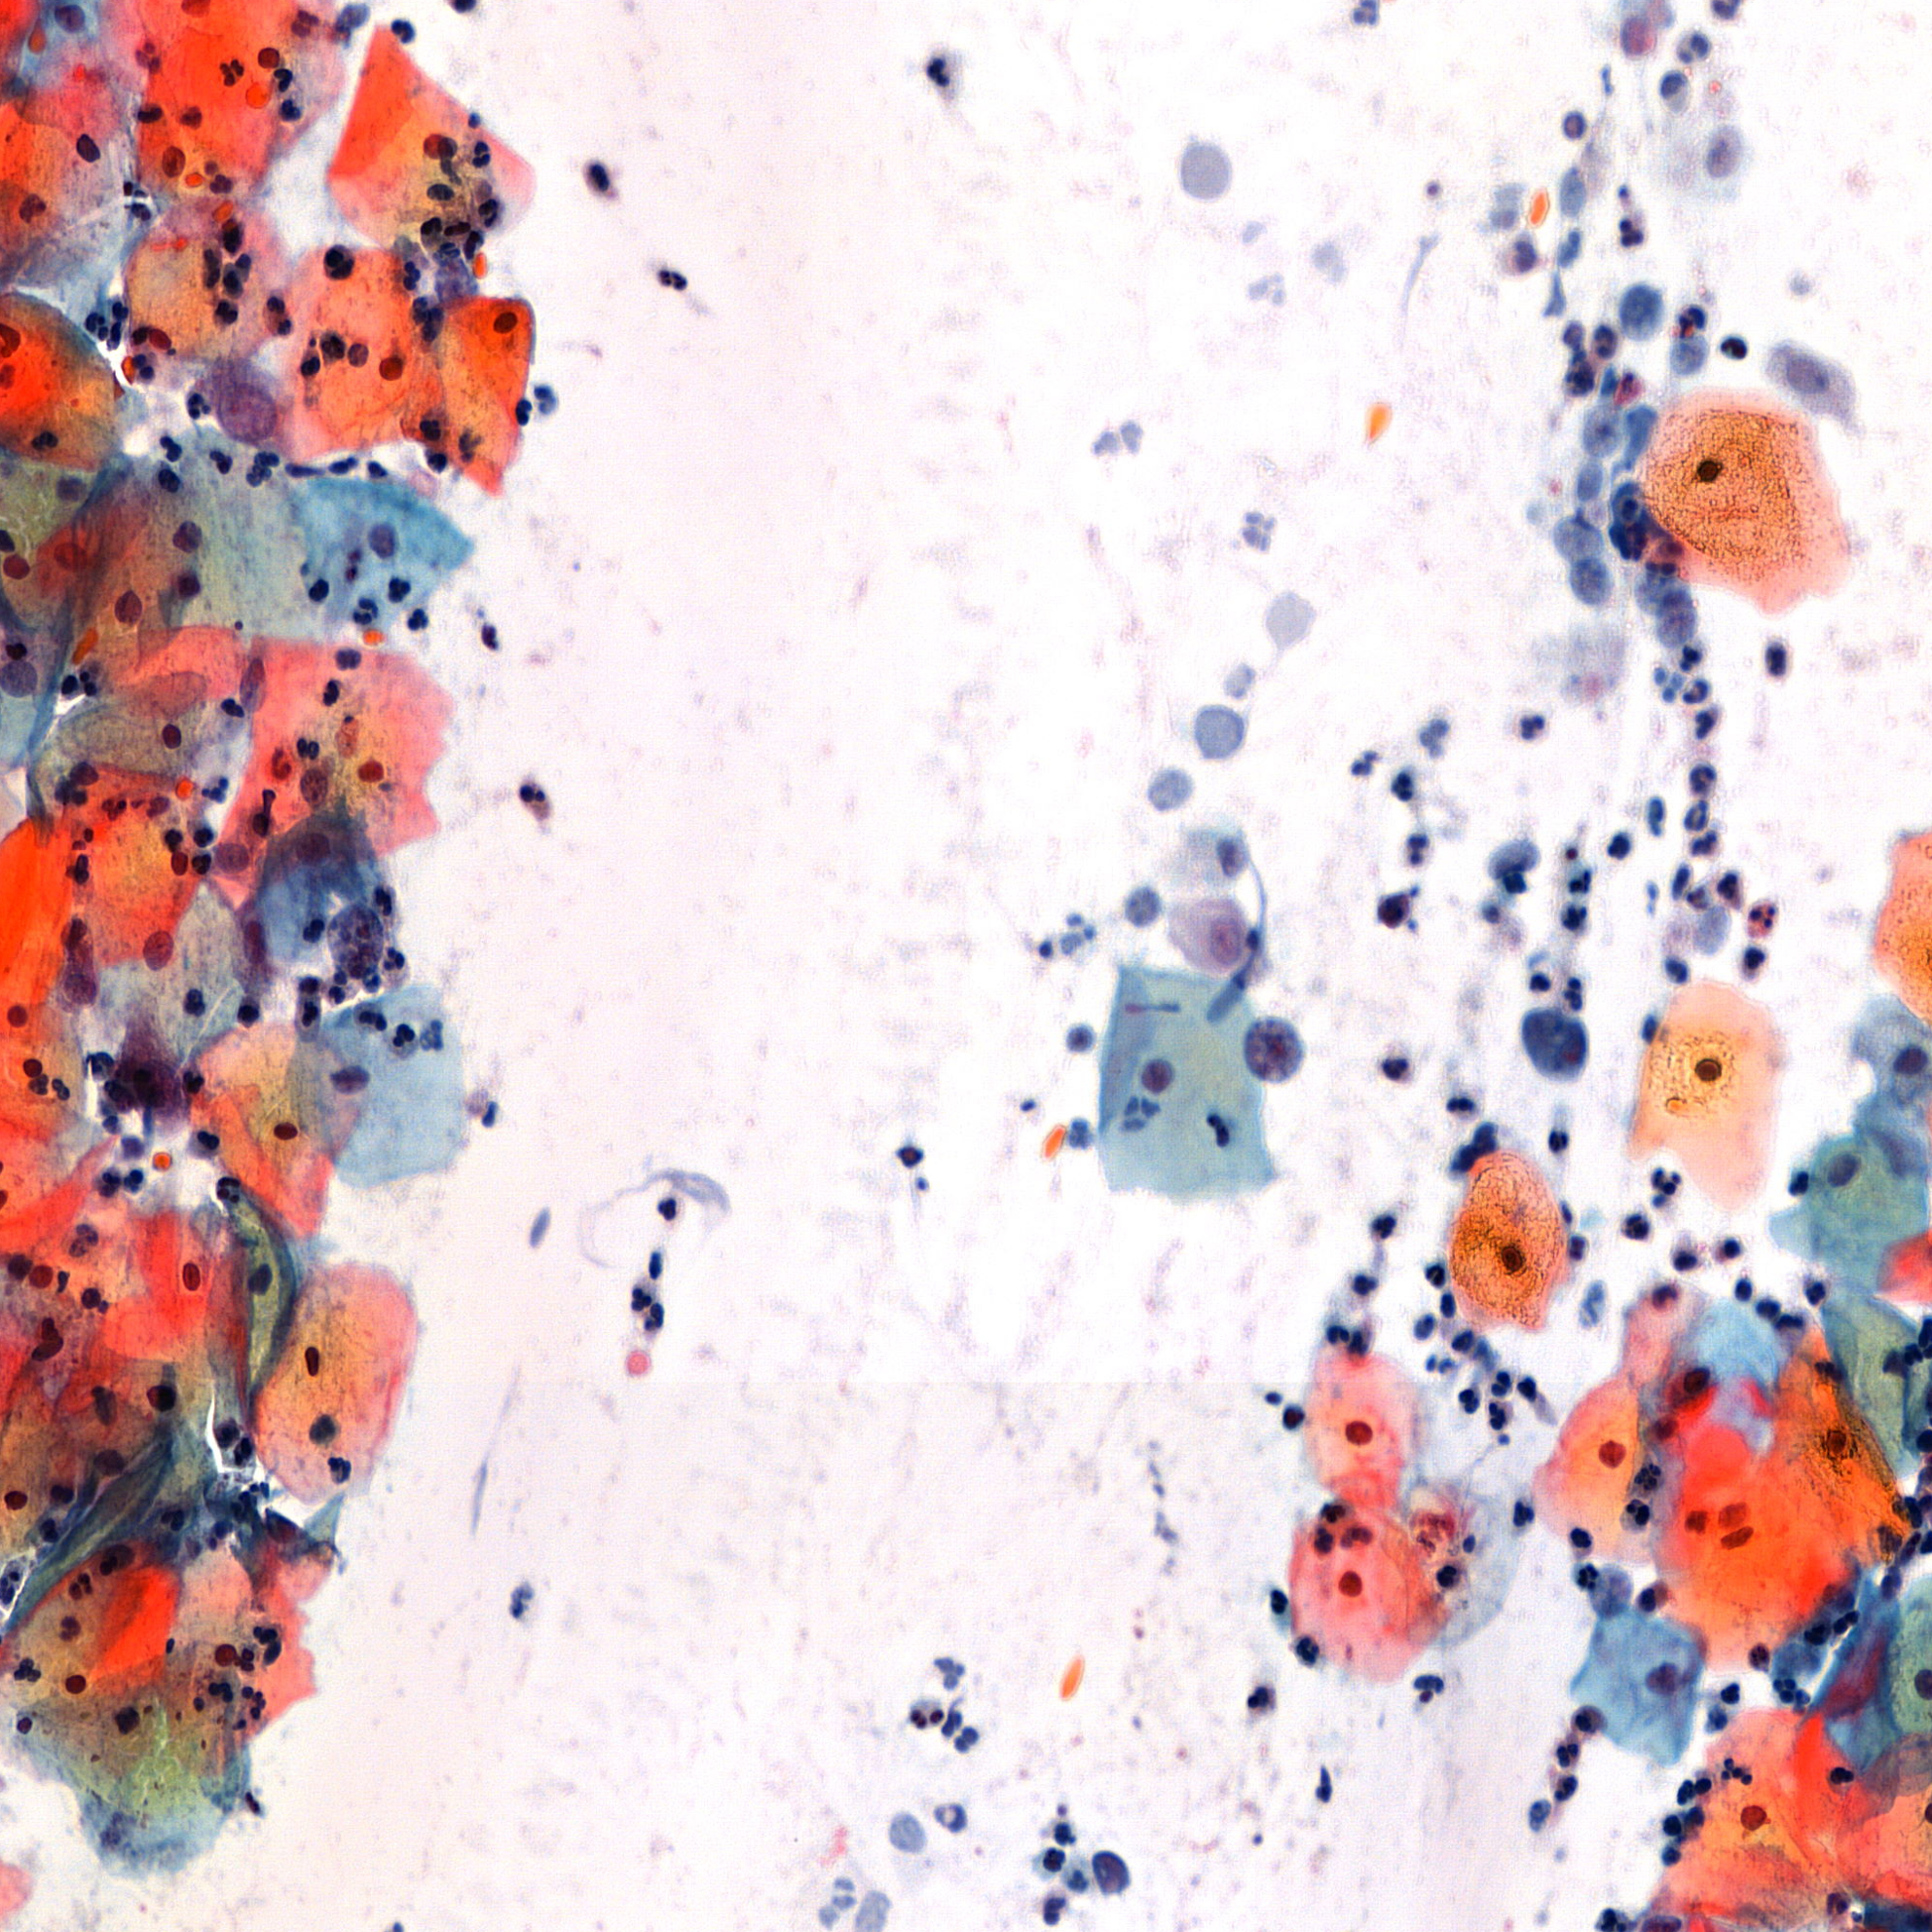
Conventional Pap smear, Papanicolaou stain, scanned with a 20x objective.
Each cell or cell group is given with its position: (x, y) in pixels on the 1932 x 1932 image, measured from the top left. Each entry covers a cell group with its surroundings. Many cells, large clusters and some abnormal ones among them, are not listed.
Normal, NILM: (465, 185); (1196, 1077); (364, 1087); (1714, 1363); (1384, 1592); (1644, 1675)
Not suitable for evaluation: (1853, 1144); (47, 1314); (1881, 1702)